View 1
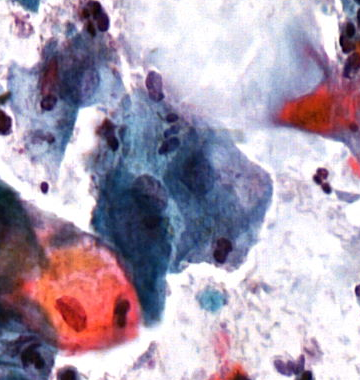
Conventional Pap smear, Papanicolaou stain, scanned with a 20x objective.
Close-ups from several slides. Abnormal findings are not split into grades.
Screening result: normal, NILM
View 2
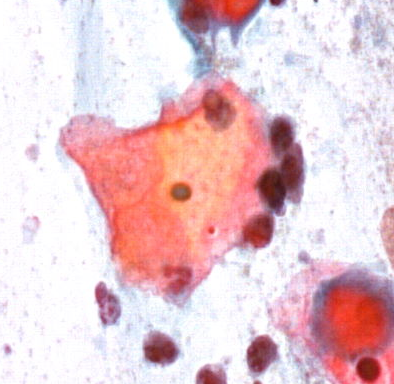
Screening result: normal, NILM
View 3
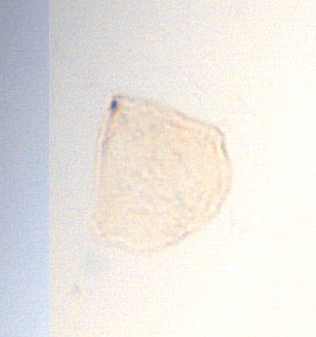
Screening result: not suitable for evaluation